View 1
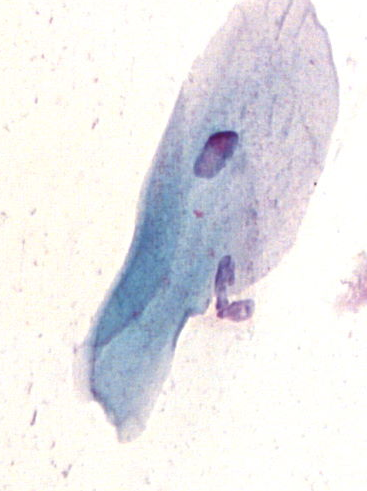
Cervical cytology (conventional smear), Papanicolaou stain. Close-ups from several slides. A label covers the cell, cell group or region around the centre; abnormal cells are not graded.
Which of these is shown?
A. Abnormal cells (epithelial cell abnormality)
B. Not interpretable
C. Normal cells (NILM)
C. Normal cells (NILM)
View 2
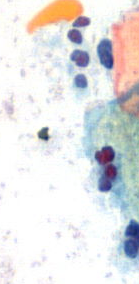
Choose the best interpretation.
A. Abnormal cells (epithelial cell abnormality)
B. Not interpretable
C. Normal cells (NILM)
B. Not interpretable
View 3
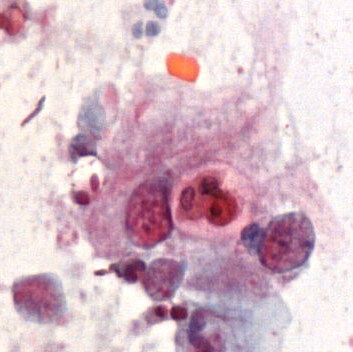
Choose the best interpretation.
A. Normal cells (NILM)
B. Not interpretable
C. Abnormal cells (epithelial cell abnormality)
C. Abnormal cells (epithelial cell abnormality)